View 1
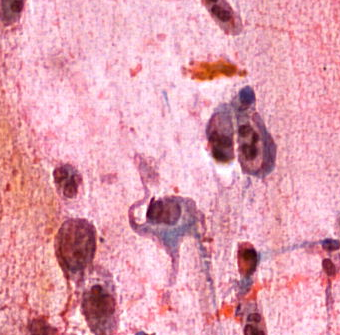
Digitized Pap smear, conventional preparation.
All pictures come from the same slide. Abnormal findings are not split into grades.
Screening result: not interpretable
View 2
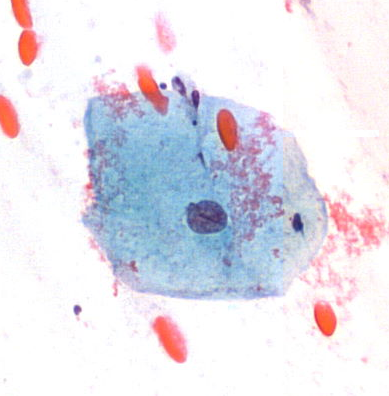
Screening result: negative for intraepithelial lesion or malignancy (NILM)
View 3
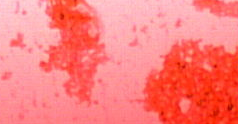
Screening result: not interpretable